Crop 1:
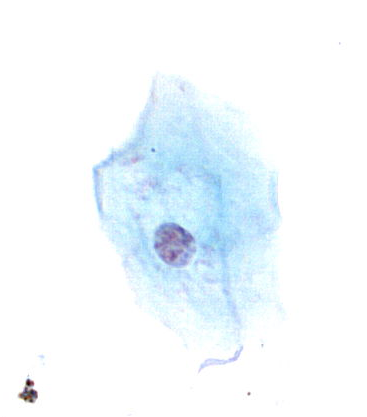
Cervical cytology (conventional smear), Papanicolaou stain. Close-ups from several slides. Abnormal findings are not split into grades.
Screening result: normal cells (NILM)
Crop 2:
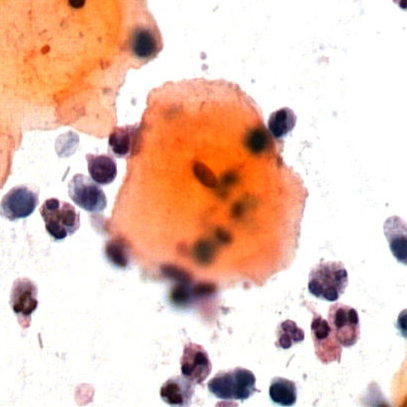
Screening result: normal cells (NILM)
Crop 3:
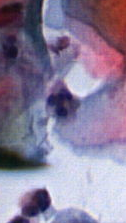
Screening result: unsuitable for assessment
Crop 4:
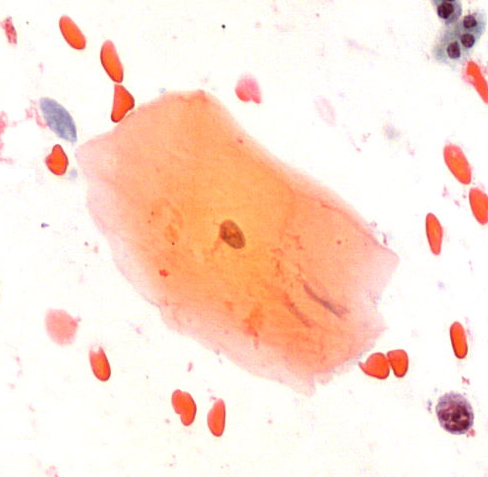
Screening result: normal cells (NILM)
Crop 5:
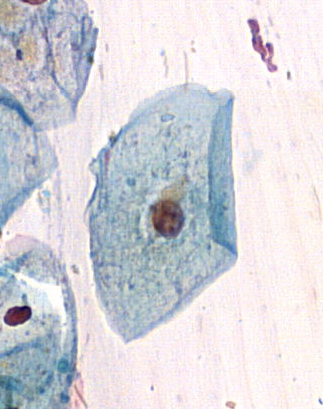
Screening result: normal cells (NILM)
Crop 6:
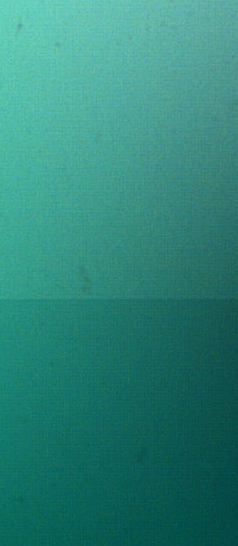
Screening result: unsuitable for assessment